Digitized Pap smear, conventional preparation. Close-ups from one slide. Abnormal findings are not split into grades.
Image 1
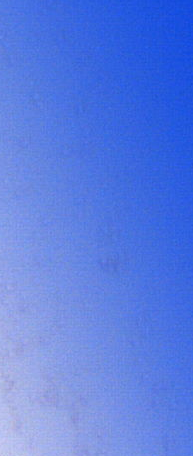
Classified as unsuitable for assessment.
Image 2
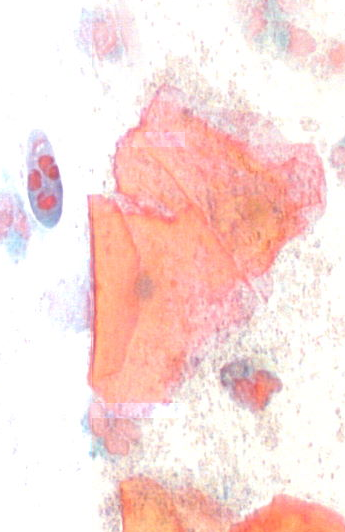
Interpretation: unsuitable for assessment.
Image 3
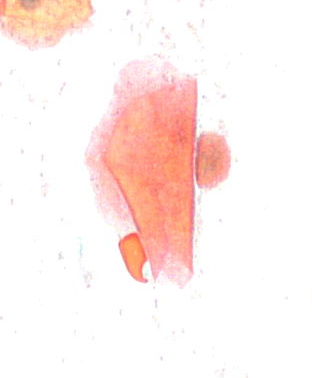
Interpretation: unsuitable for assessment.
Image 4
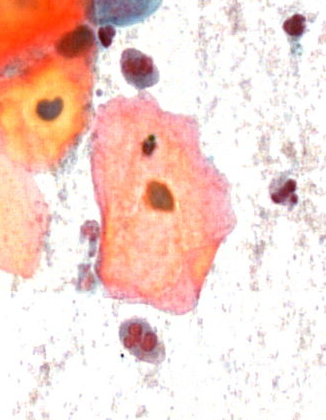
Classified as normal cells (NILM).
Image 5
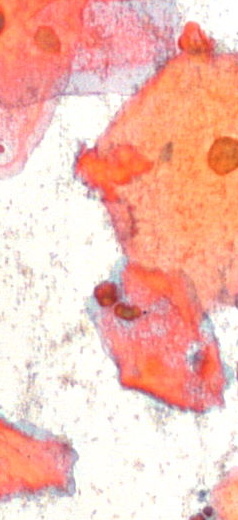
Classified as unsuitable for assessment.
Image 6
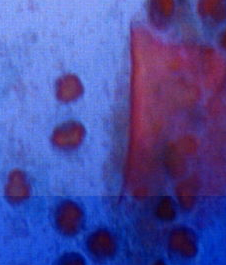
Unsuitable for assessment.
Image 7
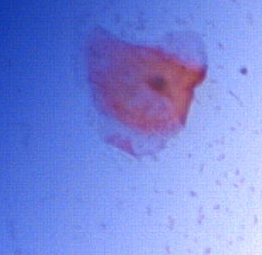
Seen here: normal cells (NILM).
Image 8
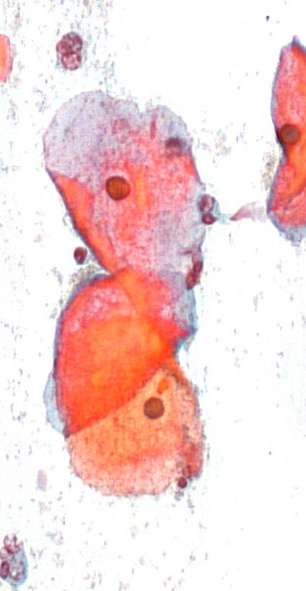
Normal cells (NILM).